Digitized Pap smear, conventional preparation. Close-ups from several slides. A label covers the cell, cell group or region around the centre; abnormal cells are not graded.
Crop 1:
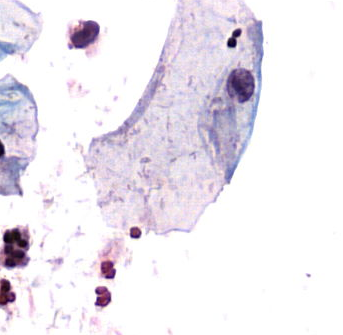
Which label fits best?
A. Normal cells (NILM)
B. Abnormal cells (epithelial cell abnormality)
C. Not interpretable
A. Normal cells (NILM)
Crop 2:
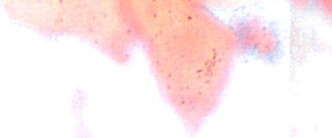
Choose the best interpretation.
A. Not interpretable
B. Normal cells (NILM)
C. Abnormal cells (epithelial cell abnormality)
A. Not interpretable